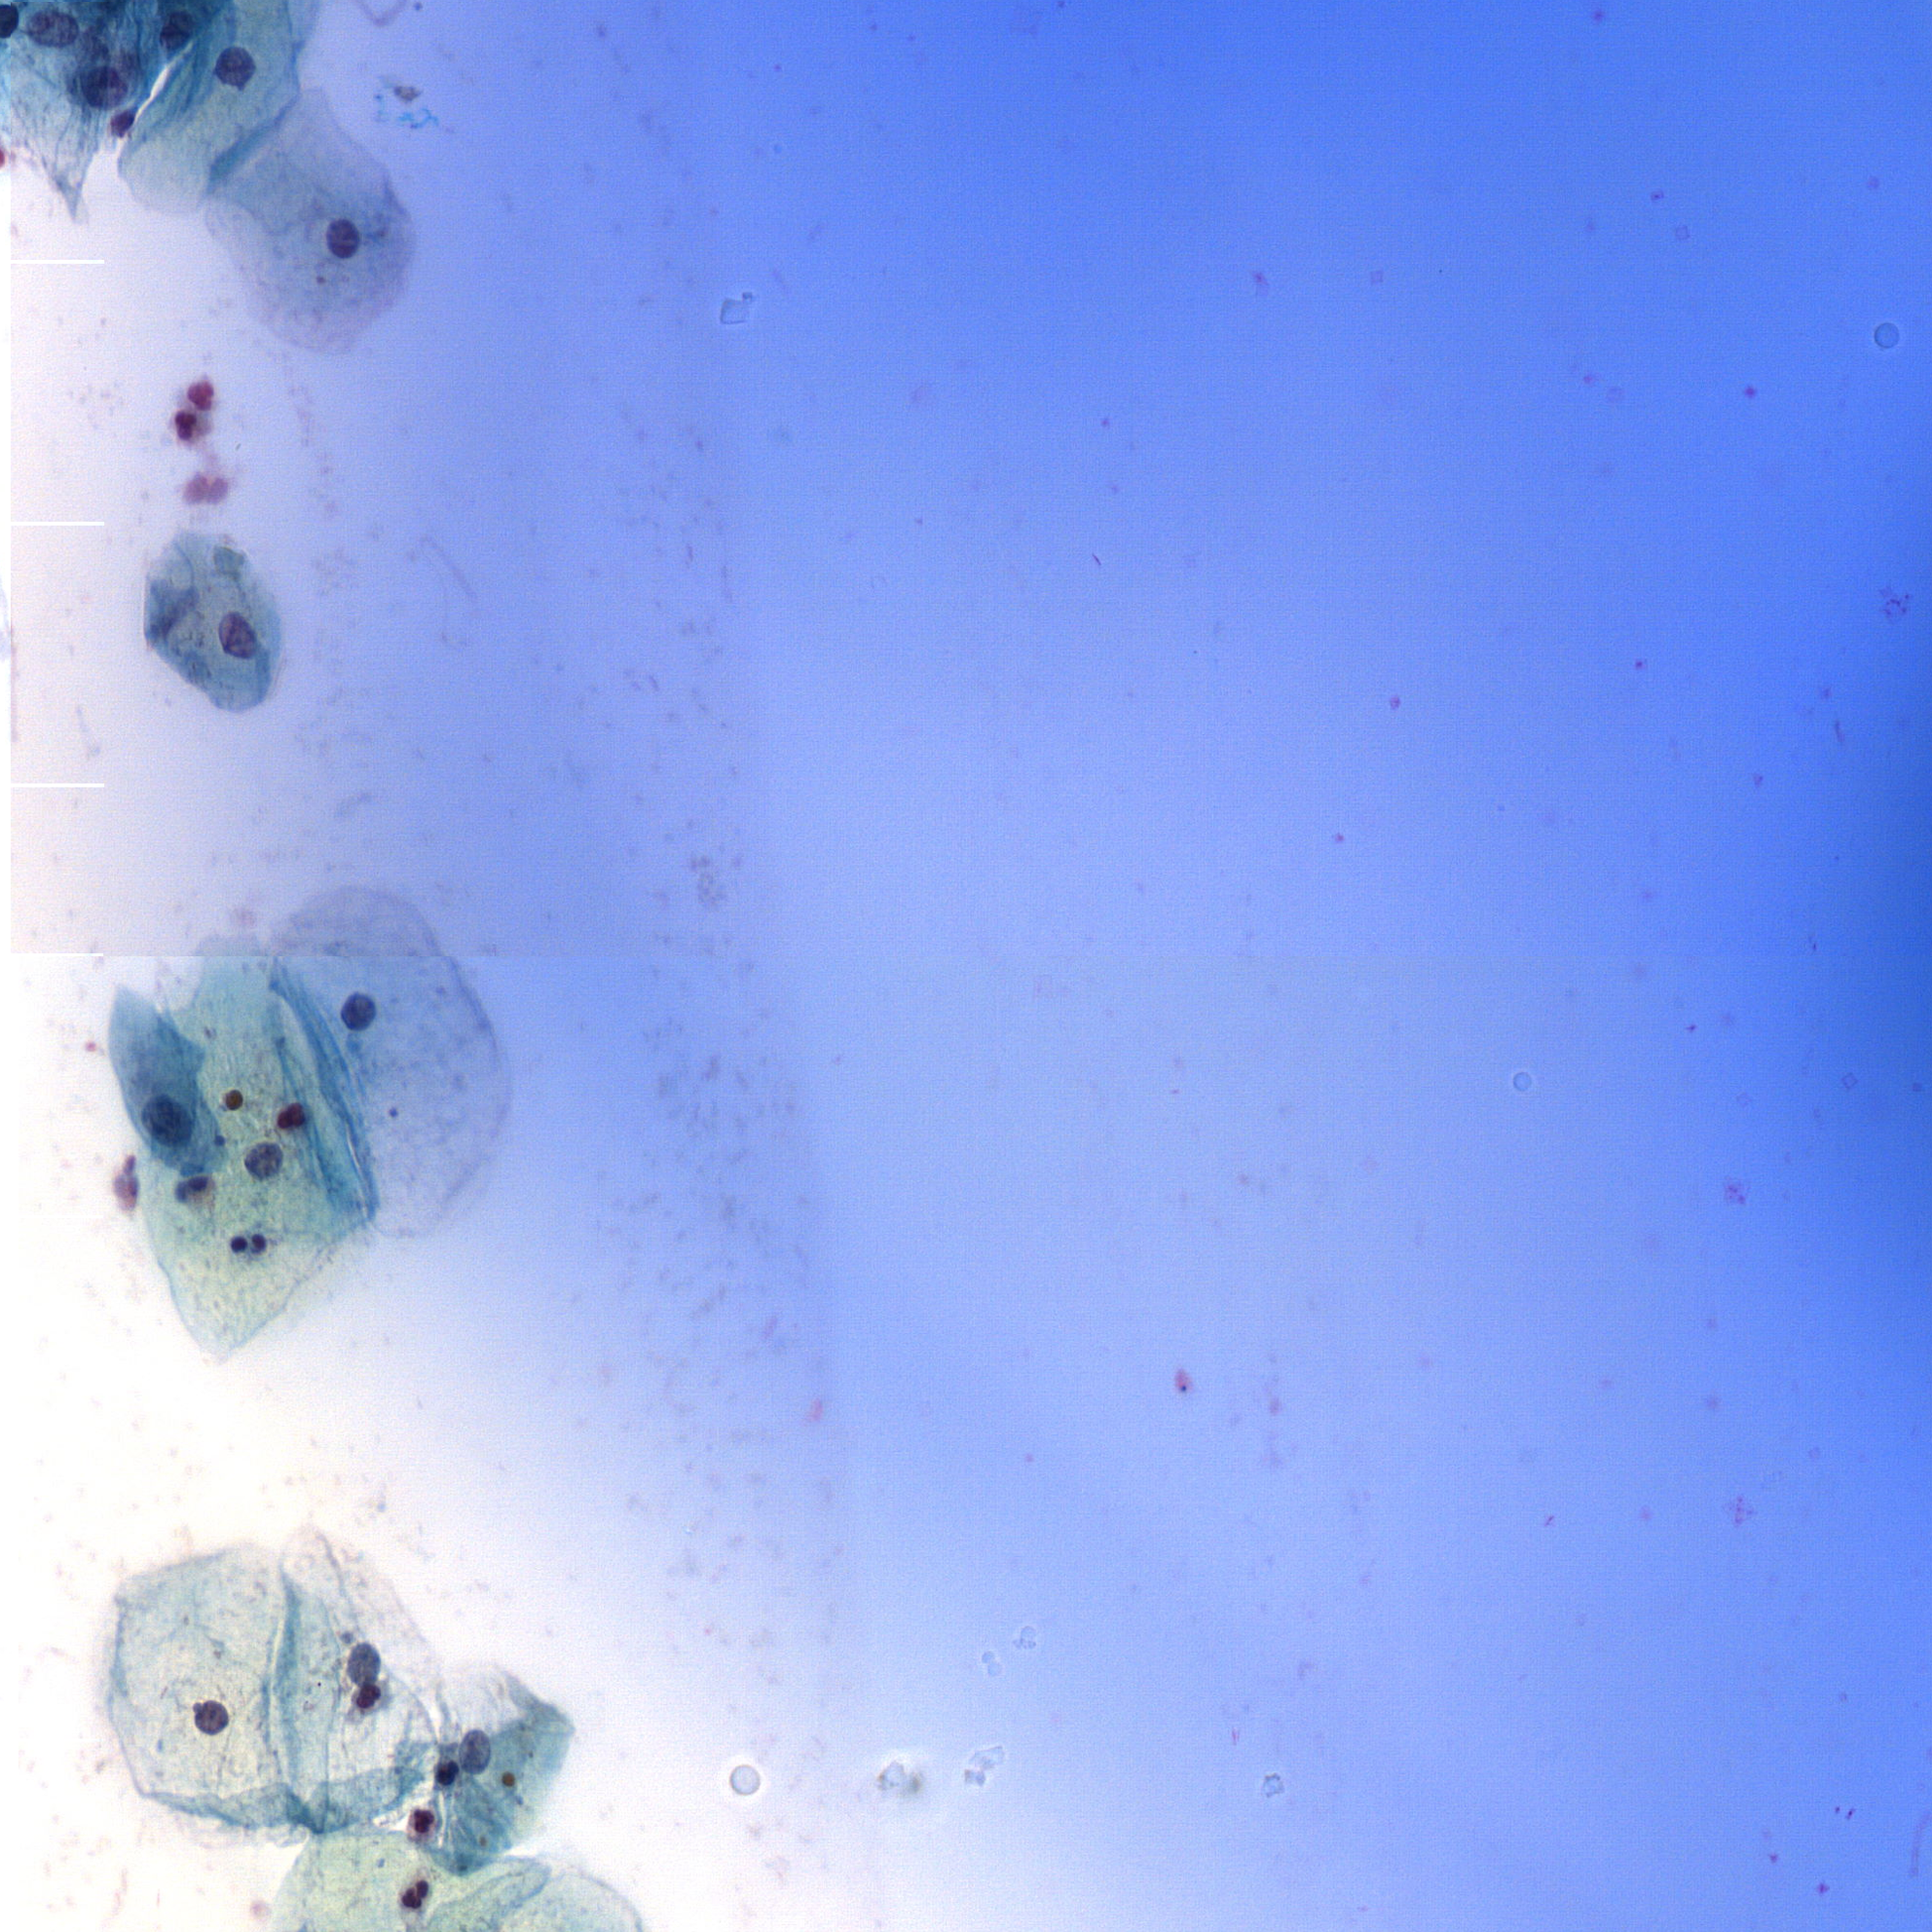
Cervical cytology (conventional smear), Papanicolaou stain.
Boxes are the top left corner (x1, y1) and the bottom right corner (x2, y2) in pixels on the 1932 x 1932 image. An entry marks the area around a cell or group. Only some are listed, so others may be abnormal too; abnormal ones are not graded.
Negative for intraepithelial lesion or malignancy (NILM) at x1=0, y1=37, x2=172, y2=278
Negative for intraepithelial lesion or malignancy (NILM) at x1=180, y1=1613, x2=385, y2=1828